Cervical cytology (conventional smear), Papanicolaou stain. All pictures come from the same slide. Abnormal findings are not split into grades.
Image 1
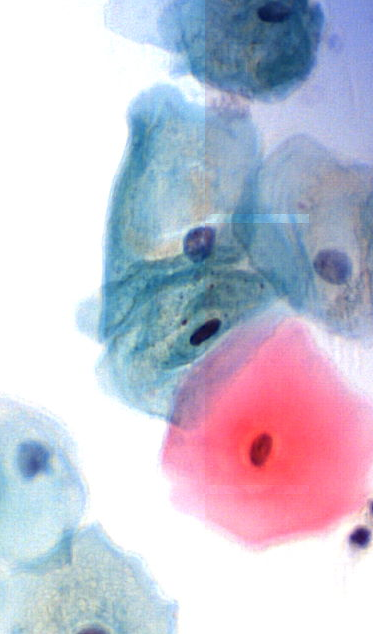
Interpretation: no epithelial abnormality (NILM).
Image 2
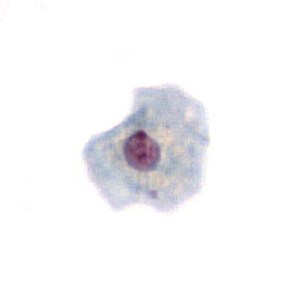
Read as no epithelial abnormality (NILM).
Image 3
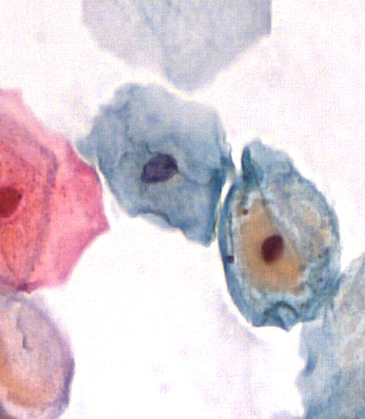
Classified as no epithelial abnormality (NILM).
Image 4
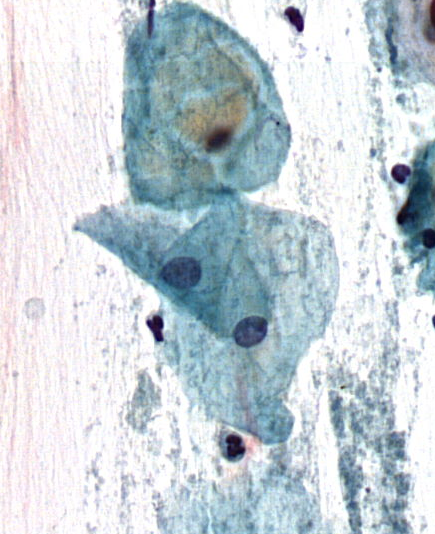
Interpretation: no epithelial abnormality (NILM).
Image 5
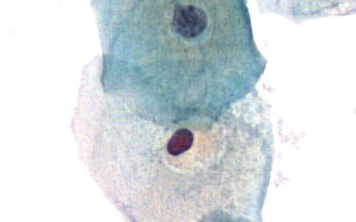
Classified as no epithelial abnormality (NILM).